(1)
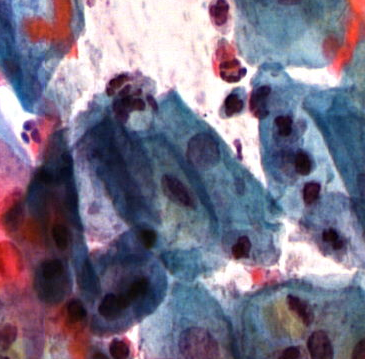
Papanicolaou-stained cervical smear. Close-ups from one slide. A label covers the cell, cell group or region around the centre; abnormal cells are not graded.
{"screening_result": "normal cells (NILM)"}
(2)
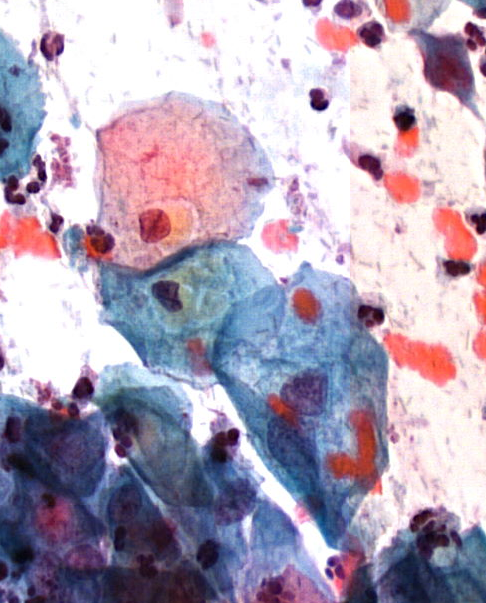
{"screening_result": "abnormal cells (epithelial cell abnormality)"}
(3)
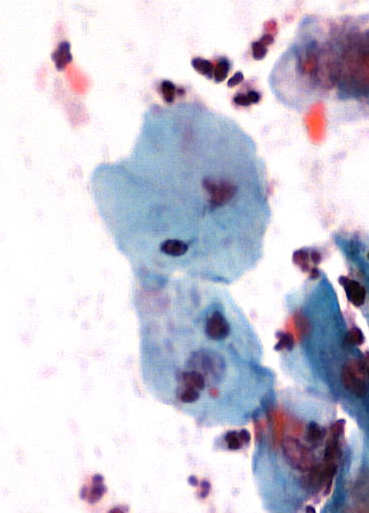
{"screening_result": "normal cells (NILM)"}
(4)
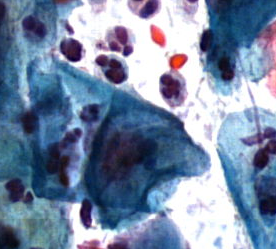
{"screening_result": "abnormal cells (epithelial cell abnormality)"}
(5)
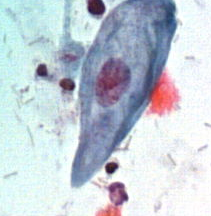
{"screening_result": "normal cells (NILM)"}
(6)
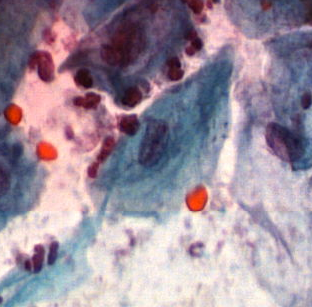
{"screening_result": "abnormal cells (epithelial cell abnormality)"}